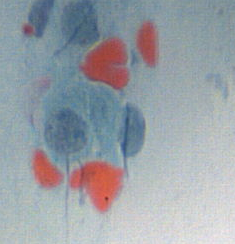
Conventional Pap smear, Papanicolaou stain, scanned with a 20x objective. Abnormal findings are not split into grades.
Seen here: normal, NILM.